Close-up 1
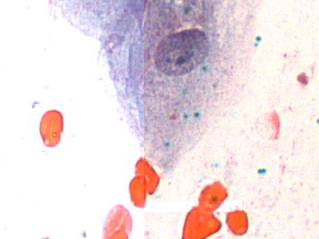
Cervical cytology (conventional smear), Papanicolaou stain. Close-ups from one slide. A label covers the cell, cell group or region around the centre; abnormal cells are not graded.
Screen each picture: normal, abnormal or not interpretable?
Classified as no epithelial abnormality (NILM).
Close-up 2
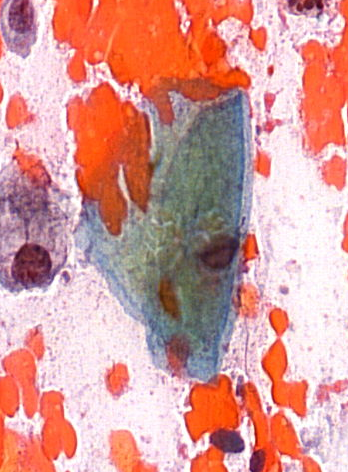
Classified as no epithelial abnormality (NILM).
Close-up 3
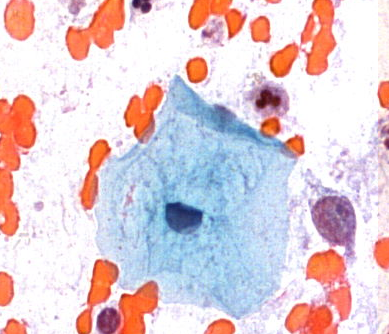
Seen here: no epithelial abnormality (NILM).